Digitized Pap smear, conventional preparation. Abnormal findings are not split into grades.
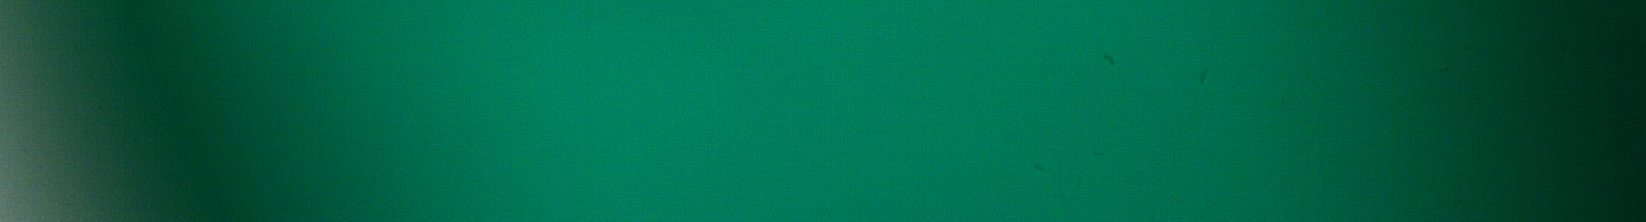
Screening result: not interpretable